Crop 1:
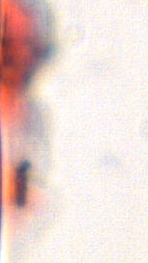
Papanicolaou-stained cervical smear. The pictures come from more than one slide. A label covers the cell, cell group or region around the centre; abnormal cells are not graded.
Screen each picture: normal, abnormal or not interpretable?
Classified as not suitable for evaluation.
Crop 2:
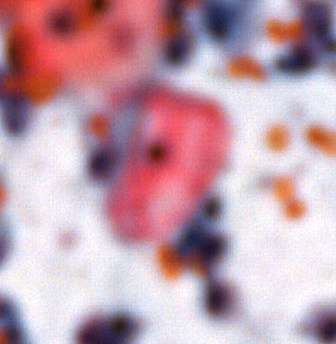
Seen here: not suitable for evaluation.
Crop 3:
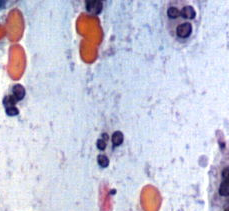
Read as not suitable for evaluation.
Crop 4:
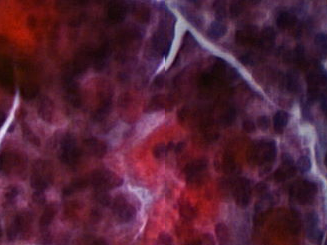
Not suitable for evaluation.
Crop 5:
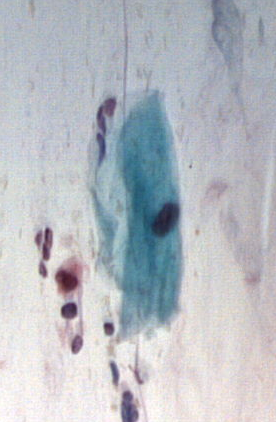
Normal cells (NILM).
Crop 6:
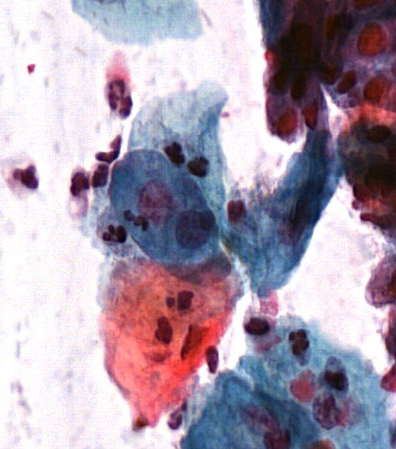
Seen here: normal cells (NILM).
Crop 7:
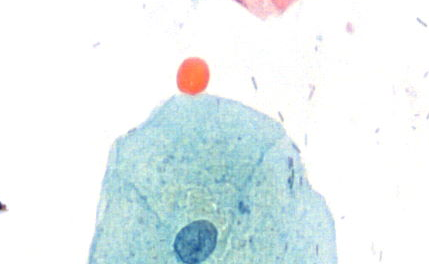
Read as normal cells (NILM).
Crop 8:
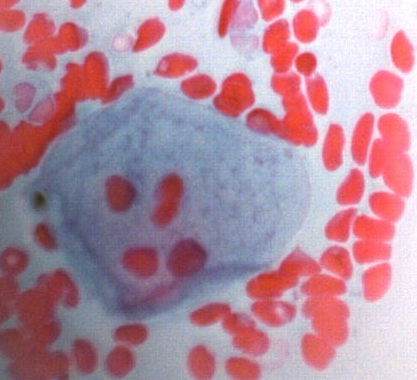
Seen here: normal cells (NILM).